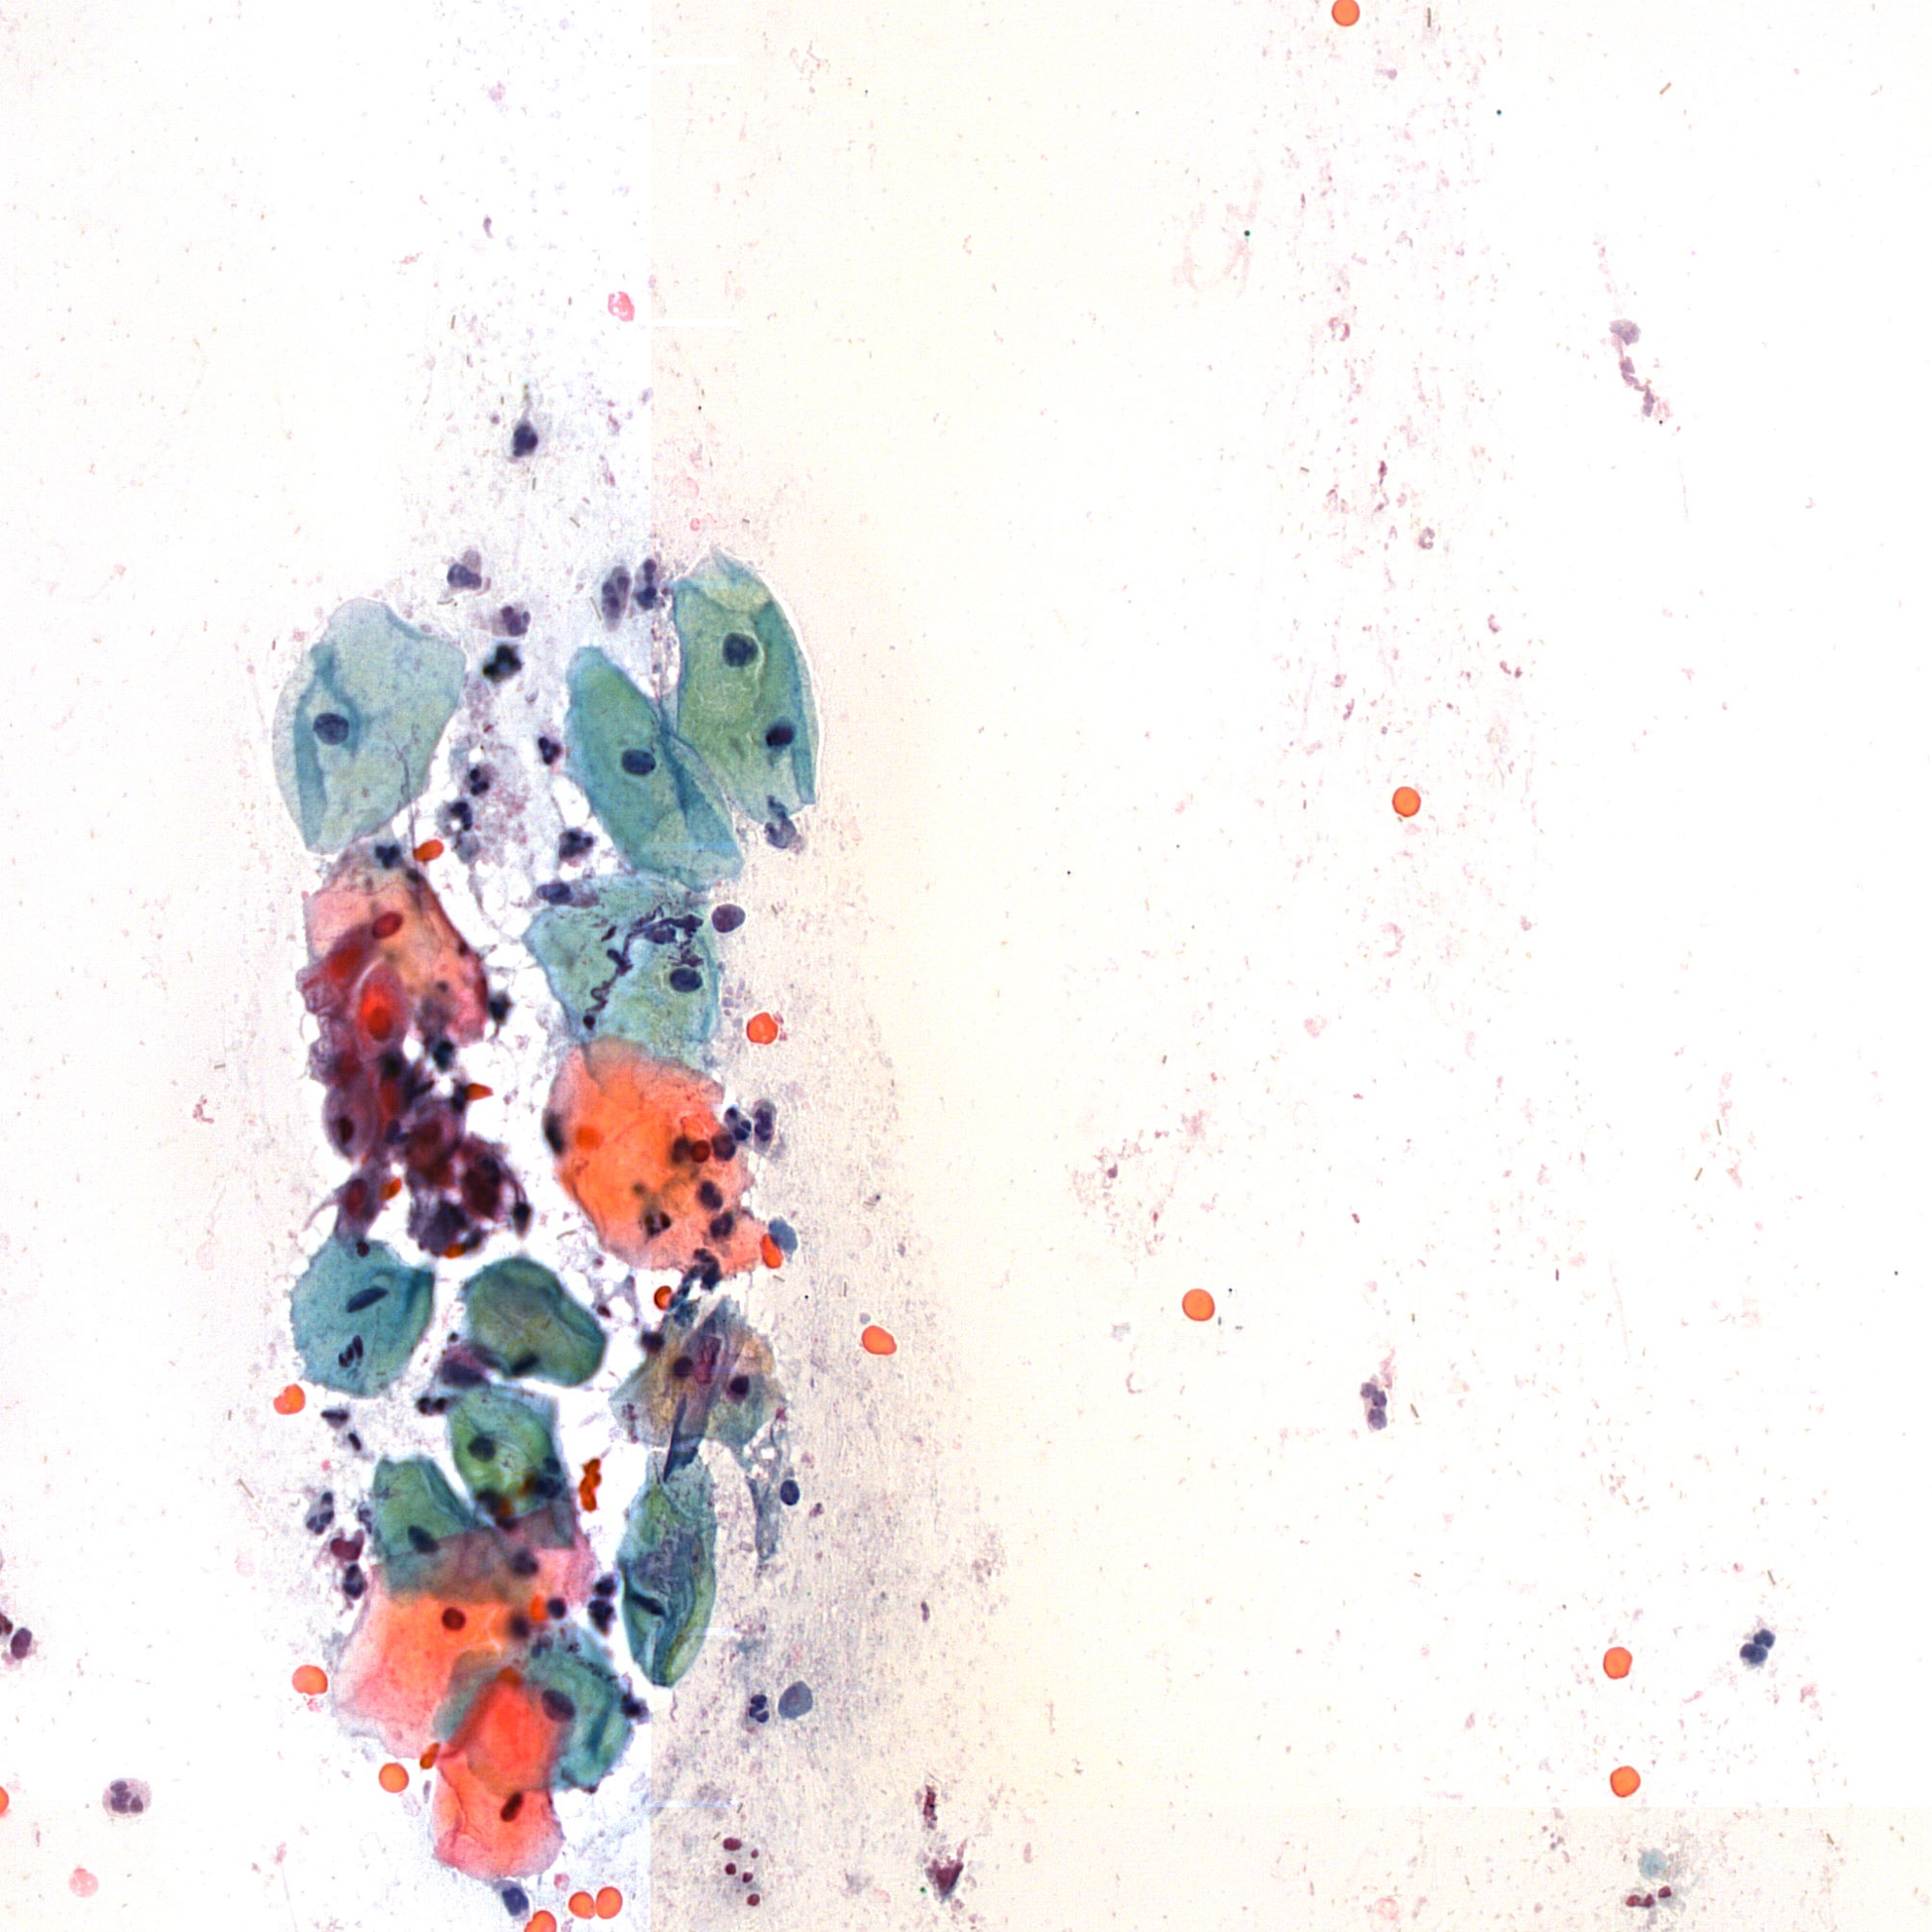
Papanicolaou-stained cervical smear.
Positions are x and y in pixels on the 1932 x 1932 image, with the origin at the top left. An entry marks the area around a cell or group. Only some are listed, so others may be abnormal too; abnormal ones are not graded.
Normal cells (NILM) at x=379, y=720
Normal cells (NILM) at x=651, y=774
Normal cells (NILM) at x=590, y=941
Normal cells (NILM) at x=438, y=1220
Normal cells (NILM) at x=362, y=1316